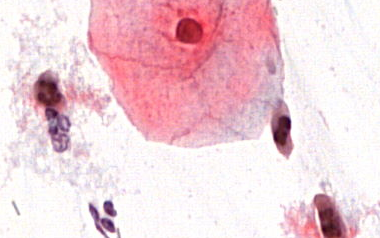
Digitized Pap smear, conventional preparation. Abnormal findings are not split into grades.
Classified as normal, NILM.